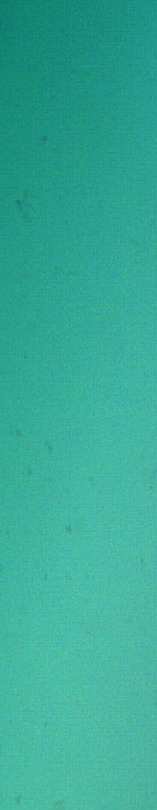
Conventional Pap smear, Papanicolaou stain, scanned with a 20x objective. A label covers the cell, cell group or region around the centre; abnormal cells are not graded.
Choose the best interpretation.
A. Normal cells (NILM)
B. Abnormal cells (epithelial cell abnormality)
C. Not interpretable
C. Not interpretable